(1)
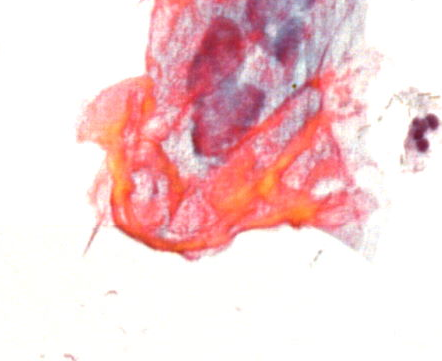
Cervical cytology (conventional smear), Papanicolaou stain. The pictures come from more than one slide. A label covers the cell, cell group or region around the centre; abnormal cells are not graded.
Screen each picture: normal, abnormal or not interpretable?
Interpretation: epithelial cell abnormality.
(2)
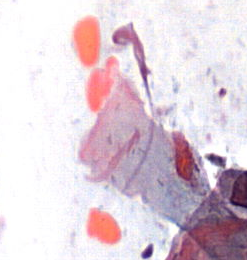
Seen here: not suitable for evaluation.
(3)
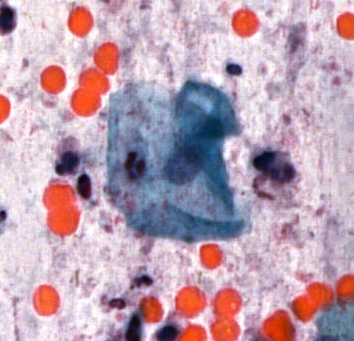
Read as normal cells (NILM).
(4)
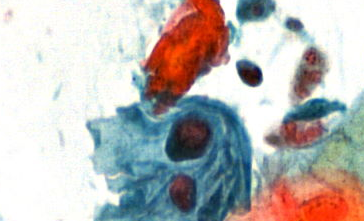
Interpretation: epithelial cell abnormality.